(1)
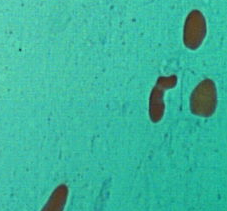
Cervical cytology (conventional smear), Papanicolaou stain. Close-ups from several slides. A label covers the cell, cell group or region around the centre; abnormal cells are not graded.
Read as unsuitable for assessment.
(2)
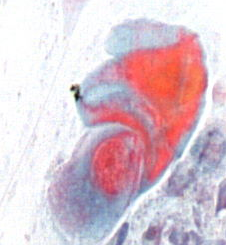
Abnormal epithelial cells.
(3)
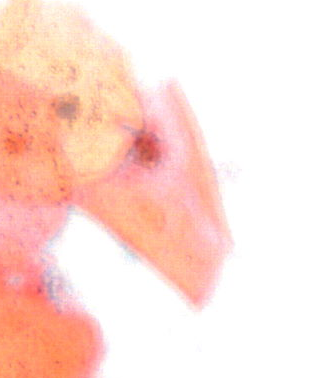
Read as unsuitable for assessment.